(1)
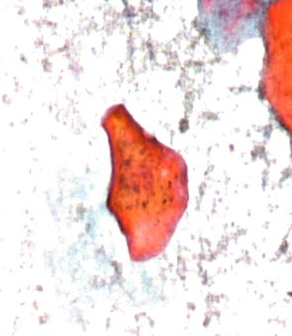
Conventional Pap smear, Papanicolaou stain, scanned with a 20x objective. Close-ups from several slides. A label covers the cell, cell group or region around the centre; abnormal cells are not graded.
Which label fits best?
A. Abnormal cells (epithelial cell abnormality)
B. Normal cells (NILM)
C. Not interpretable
C. Not interpretable
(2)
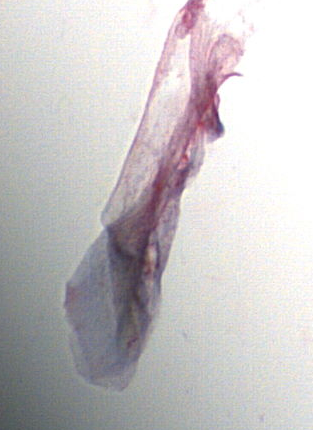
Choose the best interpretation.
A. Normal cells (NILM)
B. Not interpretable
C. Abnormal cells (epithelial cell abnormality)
B. Not interpretable